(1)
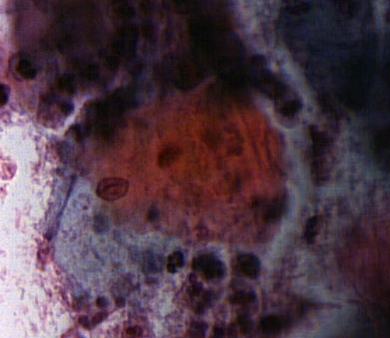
Cervical cytology (conventional smear), Papanicolaou stain.
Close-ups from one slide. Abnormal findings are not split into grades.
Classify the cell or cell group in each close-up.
Not suitable for evaluation.
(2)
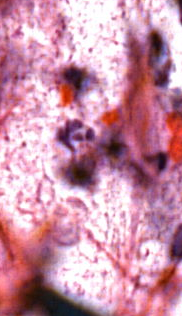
Seen here: not suitable for evaluation.
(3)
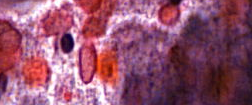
Interpretation: not suitable for evaluation.
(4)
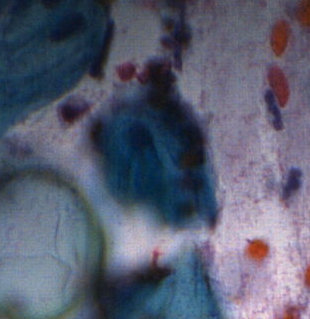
Classified as not suitable for evaluation.
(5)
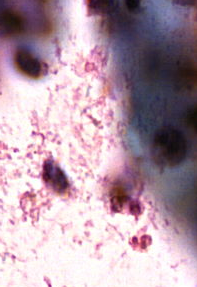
Read as not suitable for evaluation.
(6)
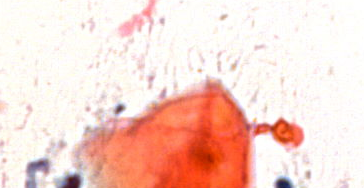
Interpretation: not suitable for evaluation.